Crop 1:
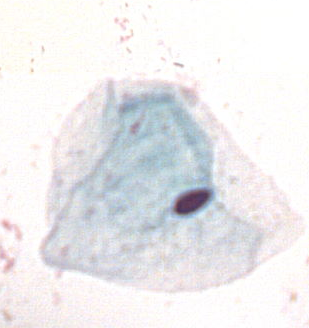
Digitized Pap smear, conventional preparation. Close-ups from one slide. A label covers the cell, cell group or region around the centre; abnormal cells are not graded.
Seen here: negative for intraepithelial lesion or malignancy (NILM).
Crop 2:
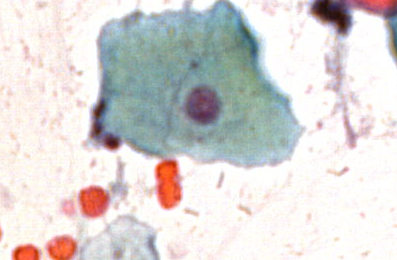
Negative for intraepithelial lesion or malignancy (NILM).
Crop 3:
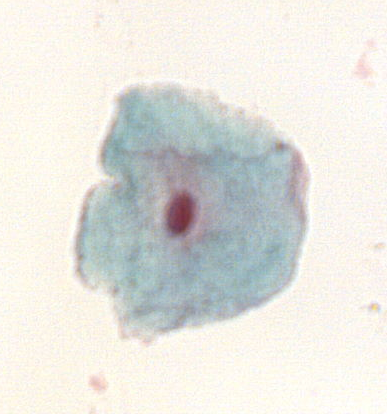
Seen here: negative for intraepithelial lesion or malignancy (NILM).
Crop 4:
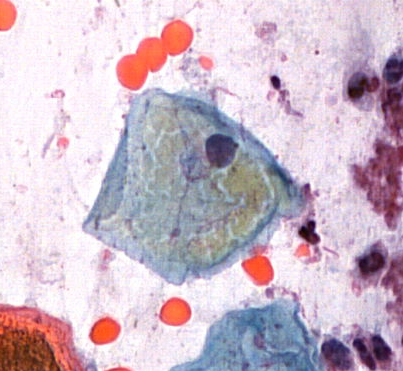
Negative for intraepithelial lesion or malignancy (NILM).
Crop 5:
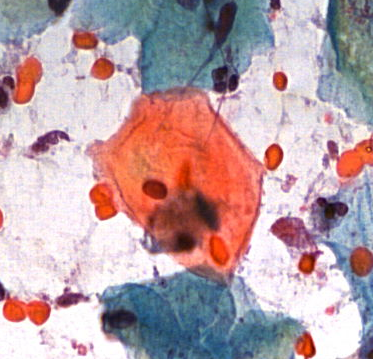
Interpretation: negative for intraepithelial lesion or malignancy (NILM).
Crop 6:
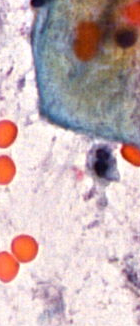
Interpretation: negative for intraepithelial lesion or malignancy (NILM).